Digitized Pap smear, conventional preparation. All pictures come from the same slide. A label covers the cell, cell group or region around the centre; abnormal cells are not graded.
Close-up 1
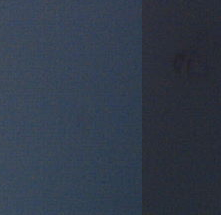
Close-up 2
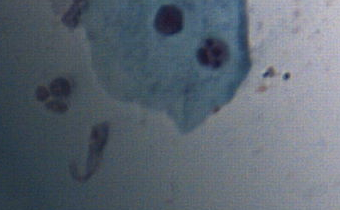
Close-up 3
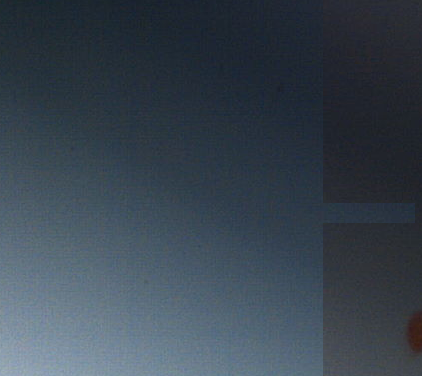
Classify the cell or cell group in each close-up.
Close-up 1: unsuitable for assessment
Close-up 2: unsuitable for assessment
Close-up 3: unsuitable for assessment